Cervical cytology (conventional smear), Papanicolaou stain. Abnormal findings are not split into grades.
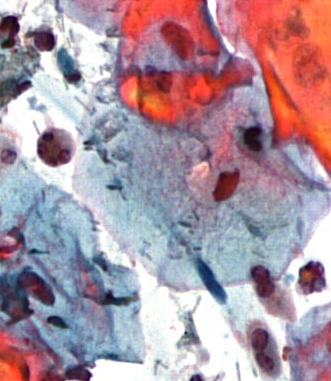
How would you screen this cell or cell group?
Read as no epithelial abnormality (NILM).